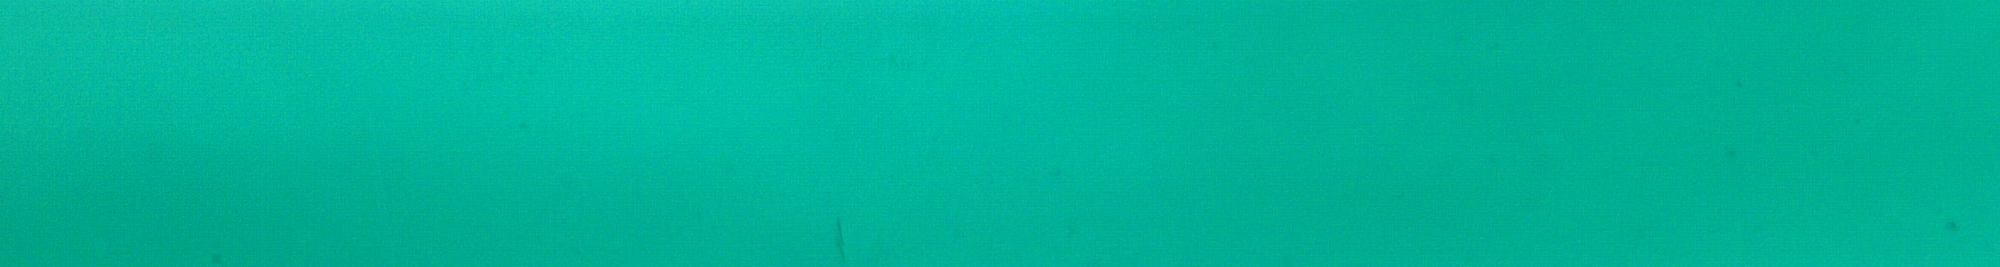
Conventional Pap smear, Papanicolaou stain, scanned with a 20x objective.
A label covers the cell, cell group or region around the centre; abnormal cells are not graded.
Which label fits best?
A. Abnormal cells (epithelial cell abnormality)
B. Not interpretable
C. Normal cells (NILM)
B. Not interpretable